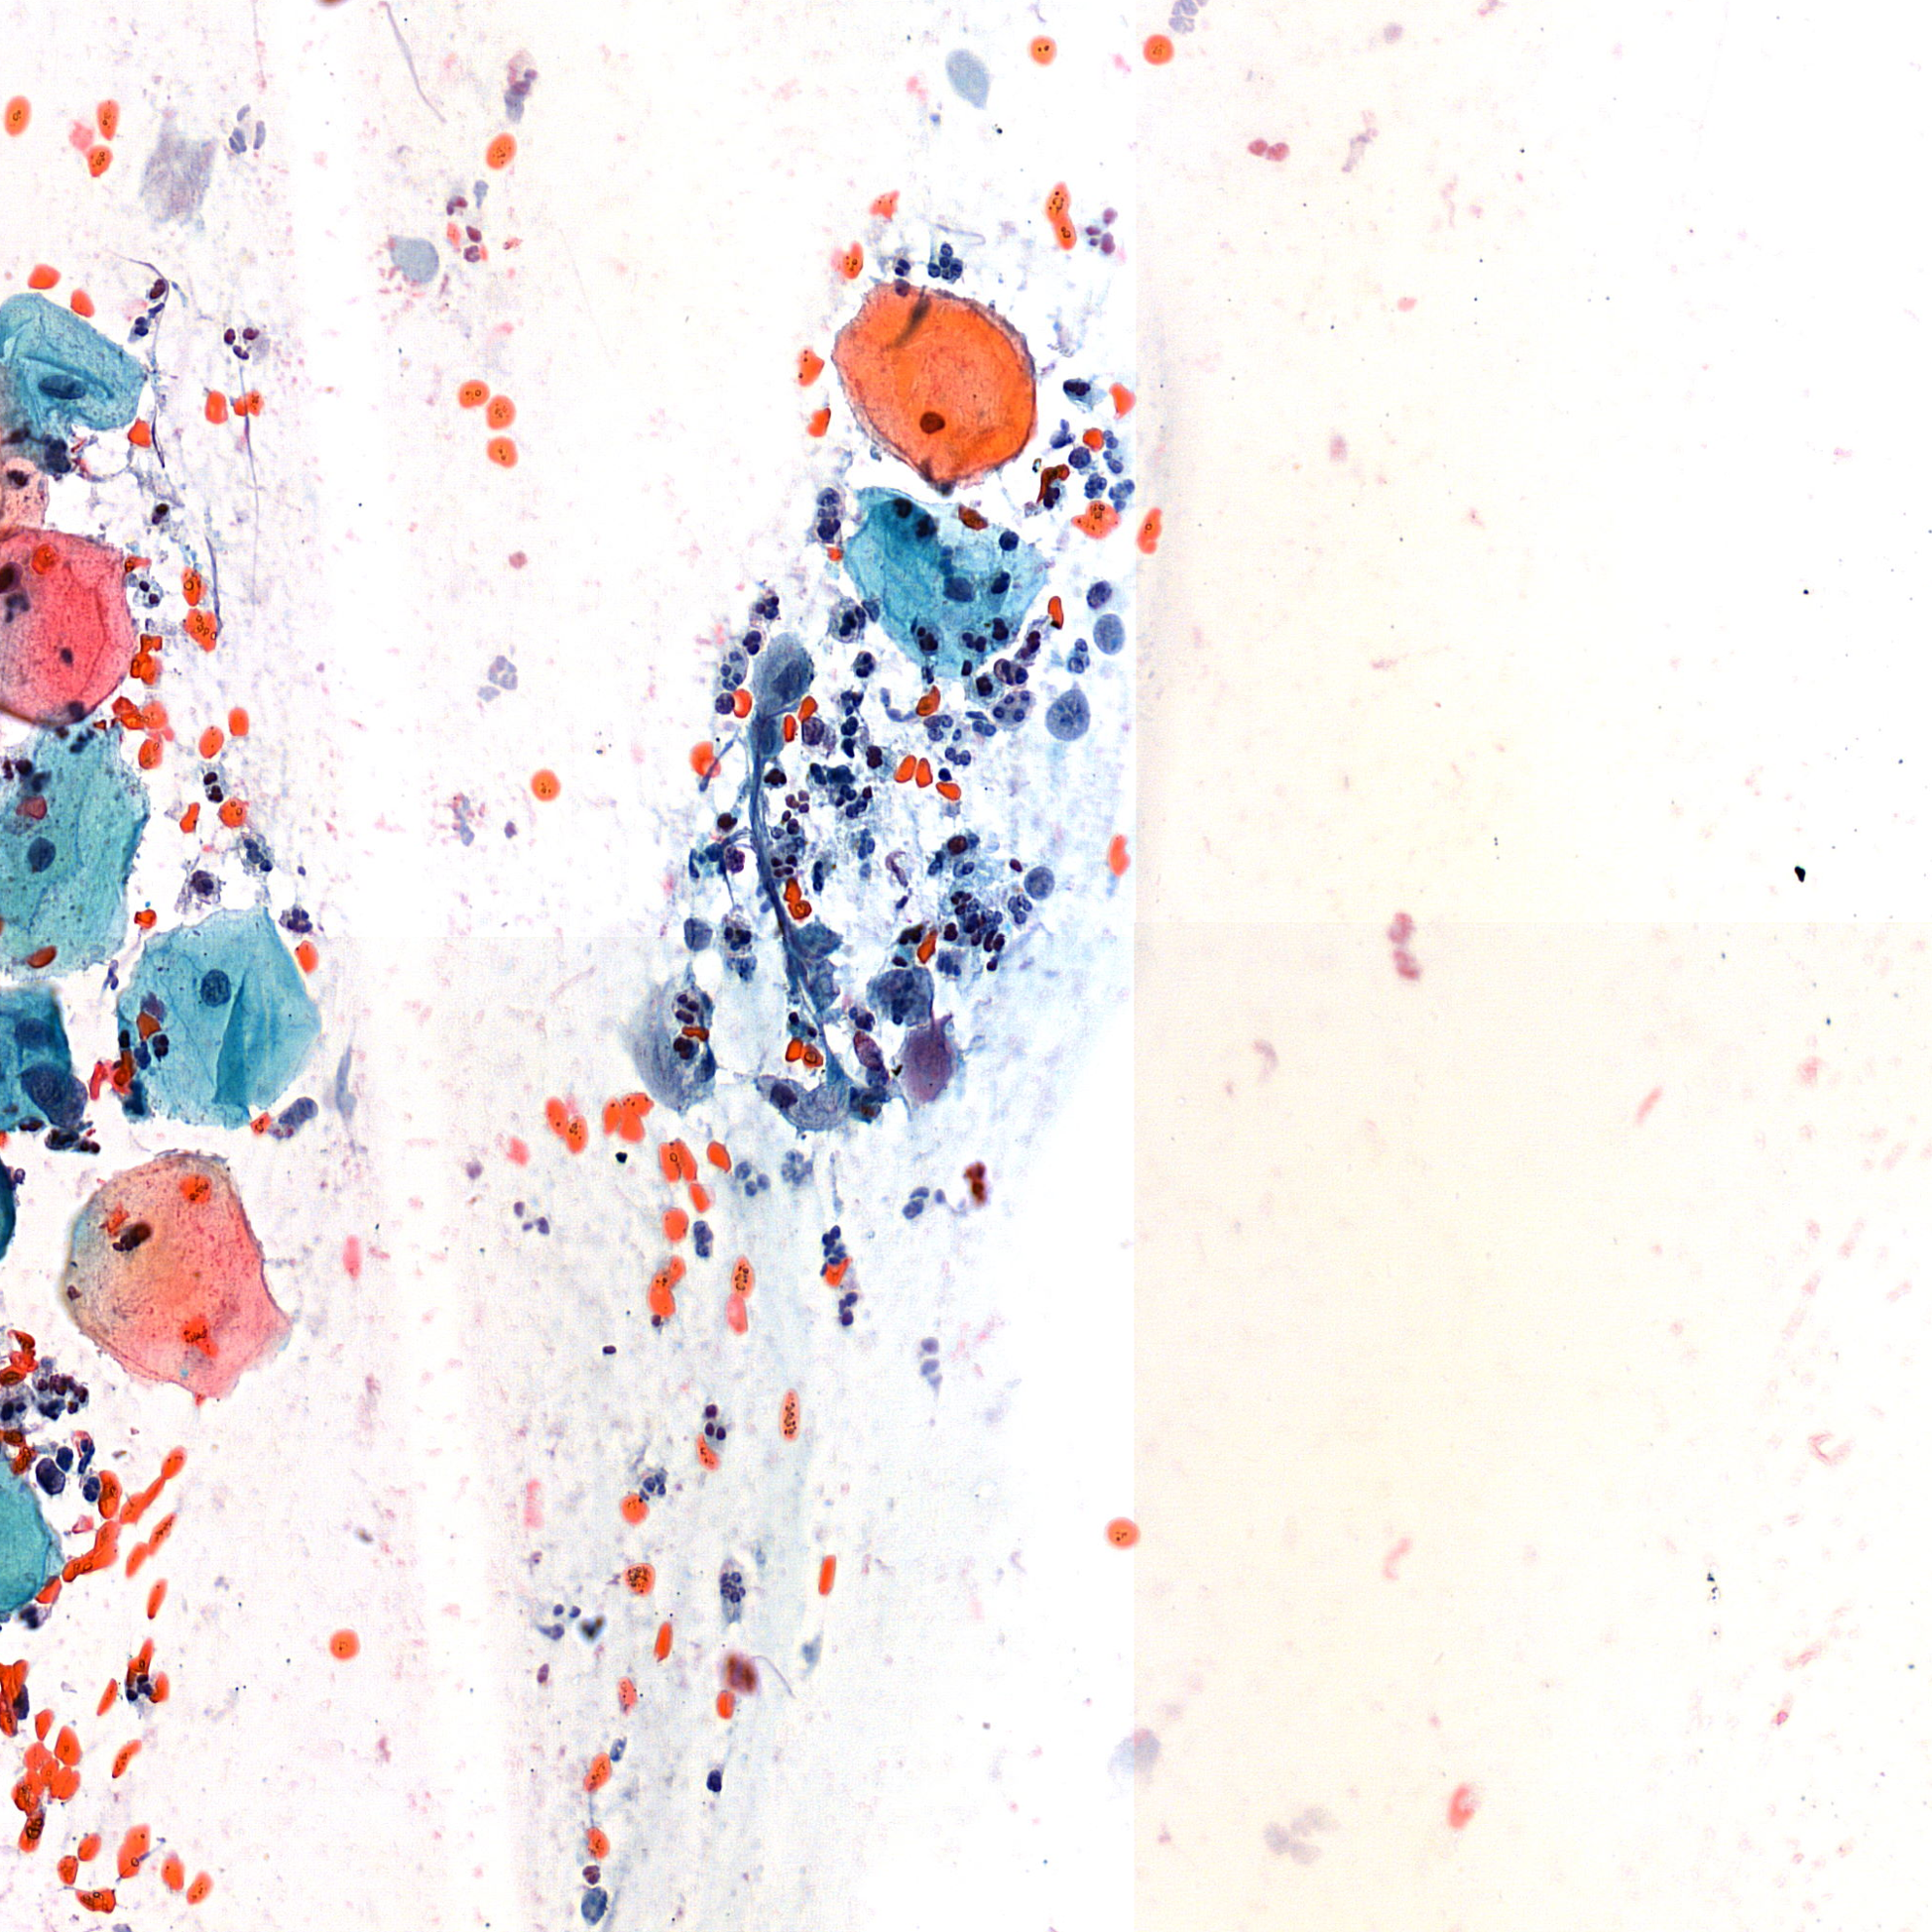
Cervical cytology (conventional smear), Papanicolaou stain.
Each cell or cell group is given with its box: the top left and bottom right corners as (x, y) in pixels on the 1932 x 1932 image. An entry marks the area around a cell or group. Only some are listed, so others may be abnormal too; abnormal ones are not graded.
- (0, 896), (162, 1215): abnormal cells (epithelial cell abnormality)
- (0, 1242), (115, 1485): not interpretable
- (0, 1547), (182, 1890): not interpretable